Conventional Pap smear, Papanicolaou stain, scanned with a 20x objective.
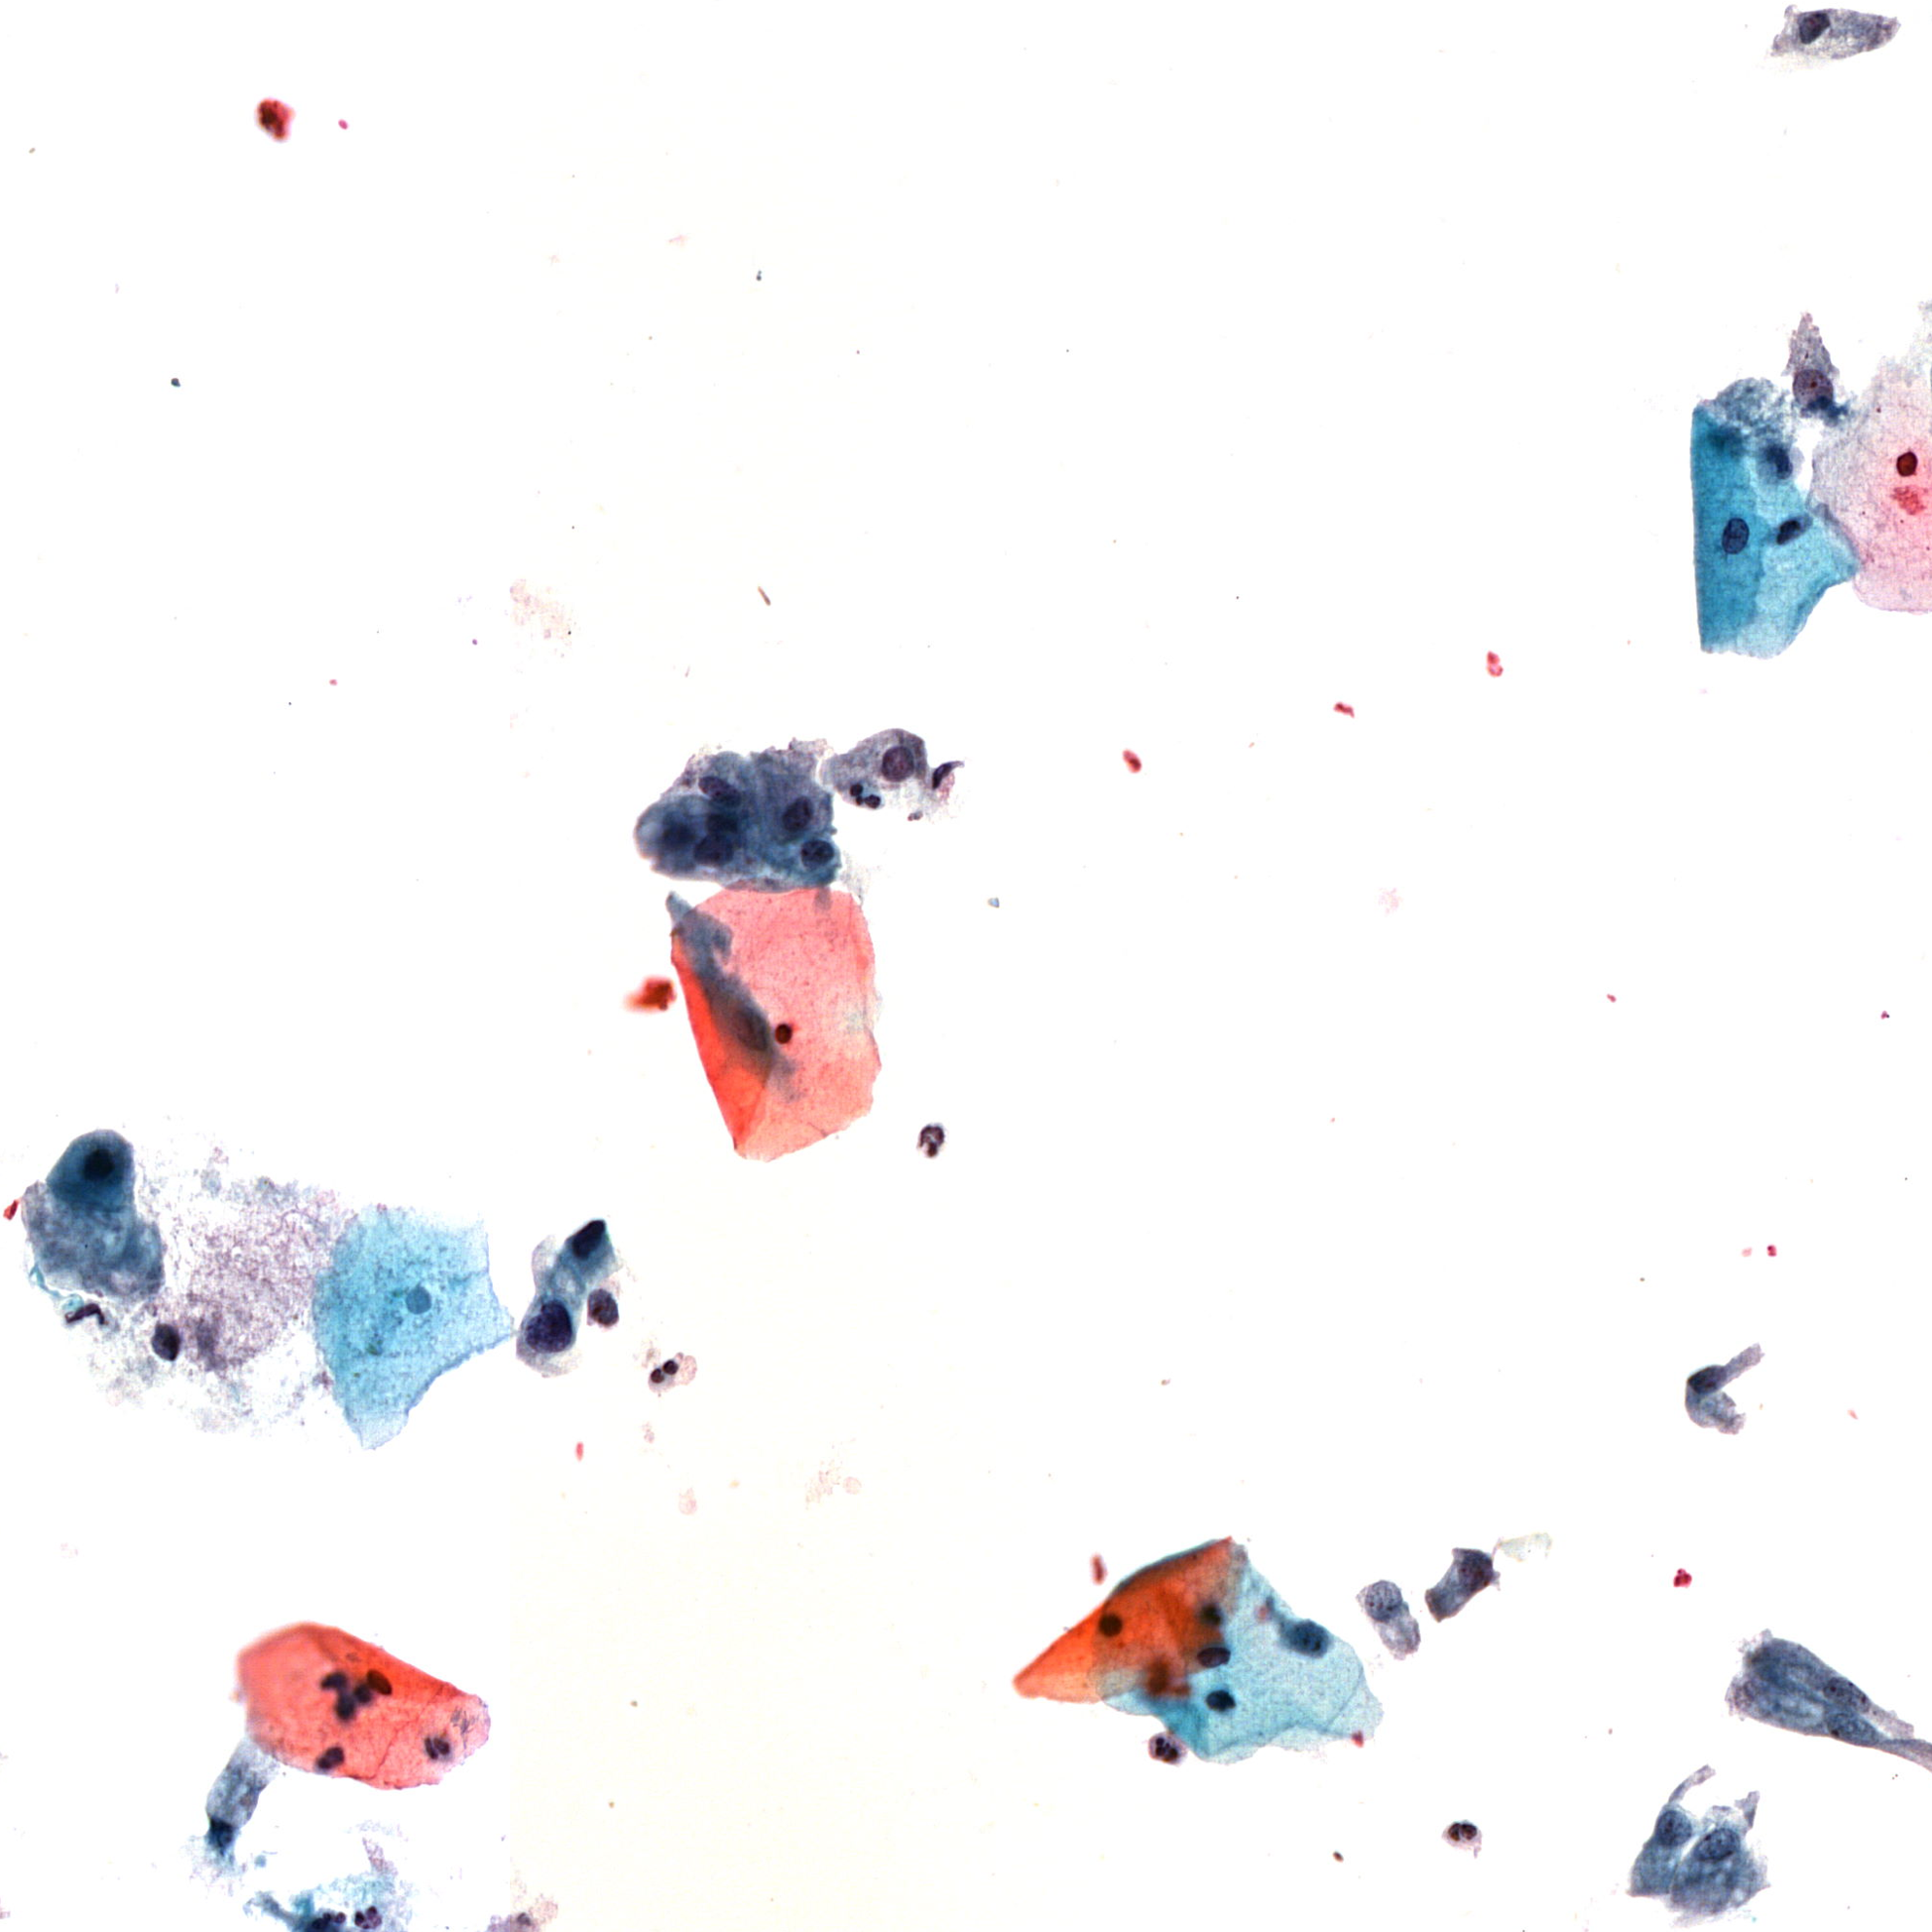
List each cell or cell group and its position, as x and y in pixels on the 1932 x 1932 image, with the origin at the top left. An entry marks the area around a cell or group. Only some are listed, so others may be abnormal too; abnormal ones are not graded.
Normal, NILM: x=409, y=1319; x=1245, y=1657; x=347, y=1711